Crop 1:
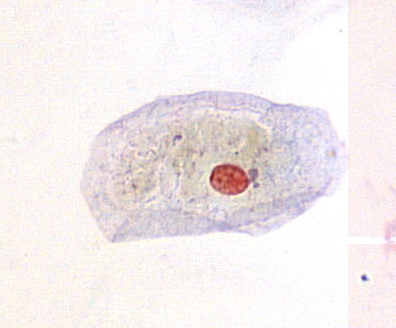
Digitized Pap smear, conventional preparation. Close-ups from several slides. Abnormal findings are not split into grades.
Seen here: normal, NILM.
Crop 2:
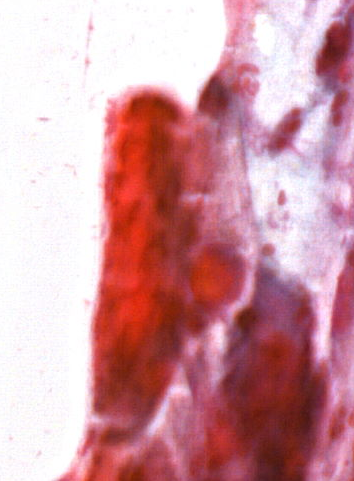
Seen here: not interpretable.
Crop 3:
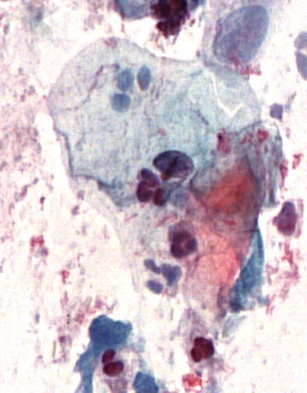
Normal, NILM.
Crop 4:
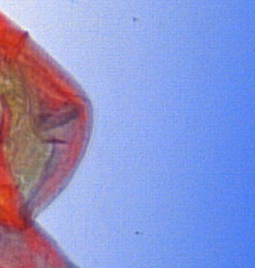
Interpretation: not interpretable.
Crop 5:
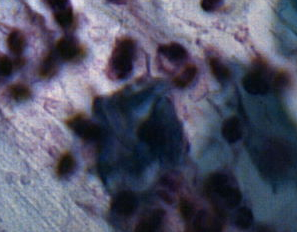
Interpretation: not interpretable.
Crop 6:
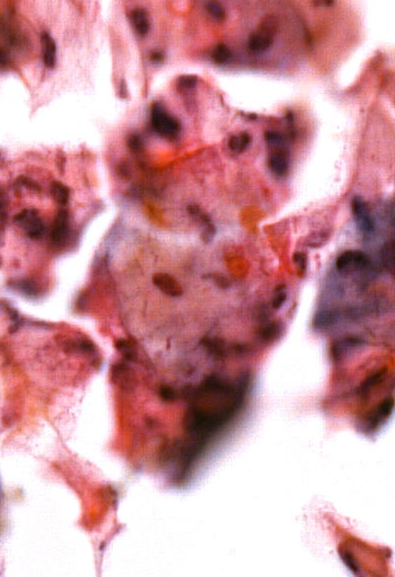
Classified as not interpretable.
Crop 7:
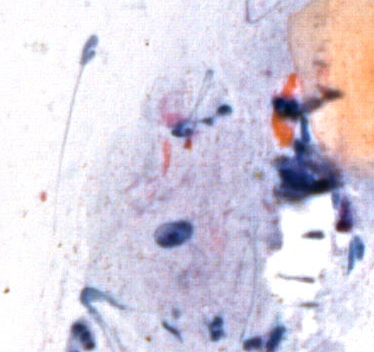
Seen here: not interpretable.
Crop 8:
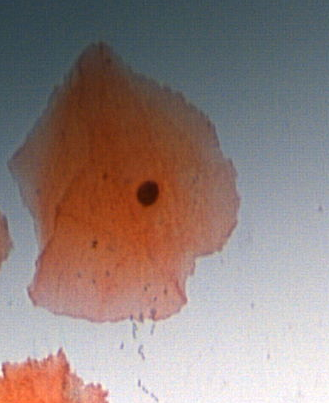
Read as normal, NILM.